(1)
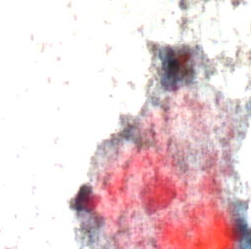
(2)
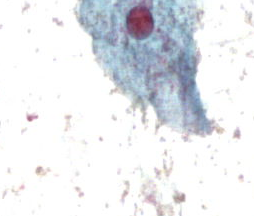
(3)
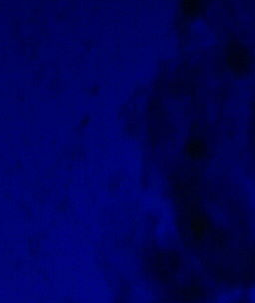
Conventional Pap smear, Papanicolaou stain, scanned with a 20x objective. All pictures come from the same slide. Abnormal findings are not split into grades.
Image 1: no epithelial abnormality (NILM)
Image 2: unsuitable for assessment
Image 3: unsuitable for assessment